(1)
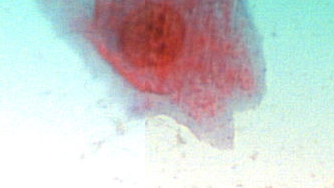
Conventional Pap smear, Papanicolaou stain, scanned with a 20x objective.
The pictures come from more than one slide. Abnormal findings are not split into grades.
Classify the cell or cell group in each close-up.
Read as abnormal epithelial cells.
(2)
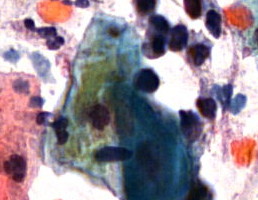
Read as negative for intraepithelial lesion or malignancy (NILM).
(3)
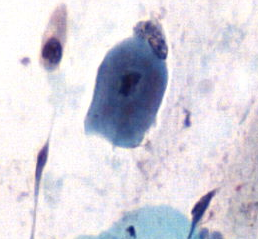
Interpretation: negative for intraepithelial lesion or malignancy (NILM).